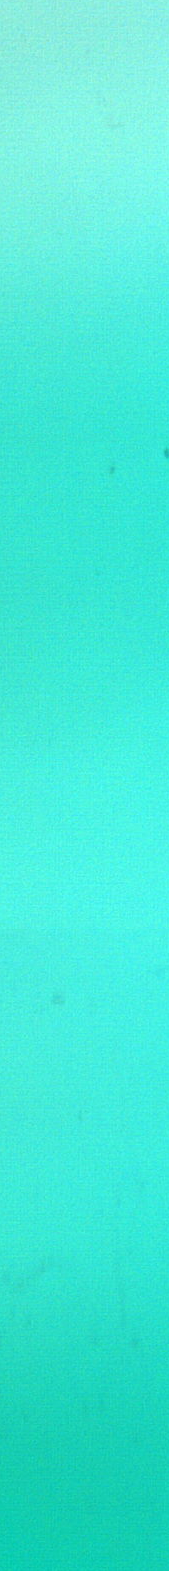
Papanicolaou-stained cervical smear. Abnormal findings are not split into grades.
Screening result: not suitable for evaluation